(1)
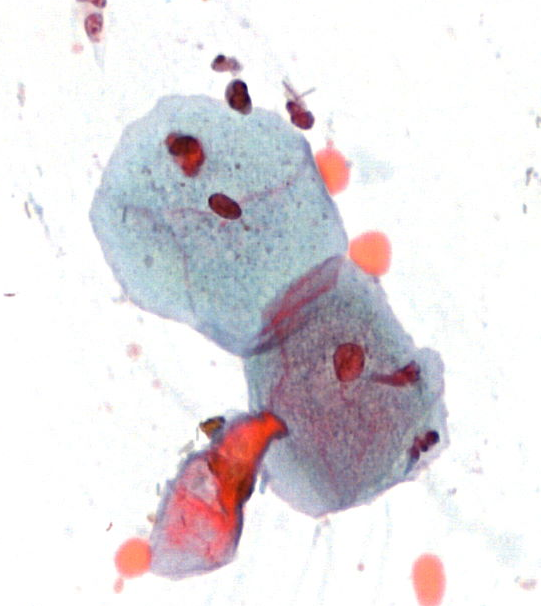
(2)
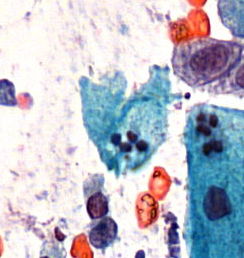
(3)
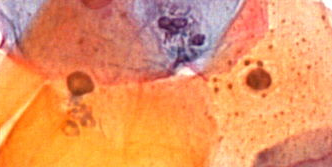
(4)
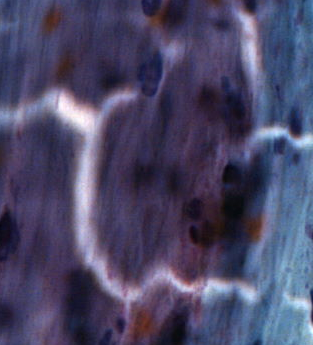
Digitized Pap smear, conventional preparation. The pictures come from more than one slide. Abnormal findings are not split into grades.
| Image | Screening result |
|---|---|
| 1 | negative for intraepithelial lesion or malignancy (NILM) |
| 2 | unsuitable for assessment |
| 3 | negative for intraepithelial lesion or malignancy (NILM) |
| 4 | unsuitable for assessment |